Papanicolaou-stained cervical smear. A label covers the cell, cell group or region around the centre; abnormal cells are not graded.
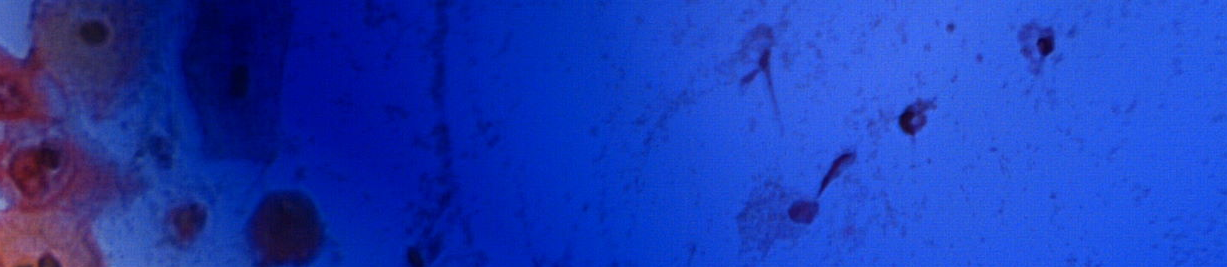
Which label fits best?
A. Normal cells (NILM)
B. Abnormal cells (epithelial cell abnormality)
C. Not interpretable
C. Not interpretable